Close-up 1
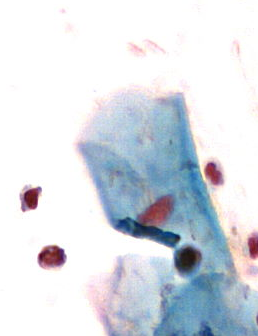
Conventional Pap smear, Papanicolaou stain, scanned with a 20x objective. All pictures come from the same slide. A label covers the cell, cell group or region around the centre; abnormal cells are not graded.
Classified as no epithelial abnormality (NILM).
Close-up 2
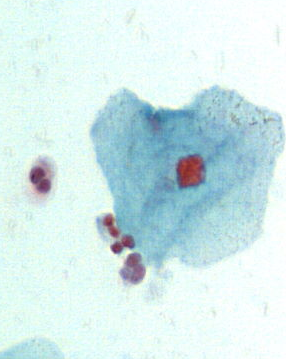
Interpretation: no epithelial abnormality (NILM).
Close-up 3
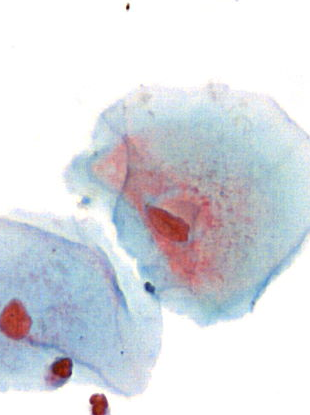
Interpretation: no epithelial abnormality (NILM).